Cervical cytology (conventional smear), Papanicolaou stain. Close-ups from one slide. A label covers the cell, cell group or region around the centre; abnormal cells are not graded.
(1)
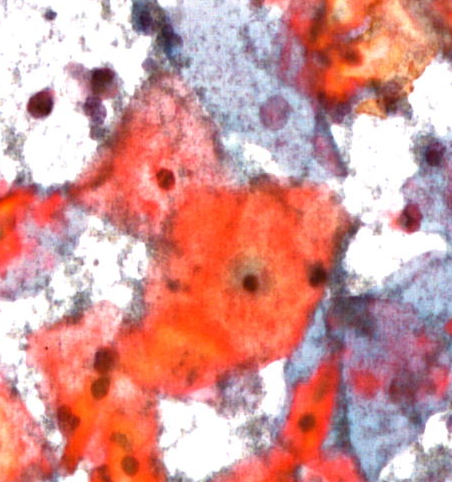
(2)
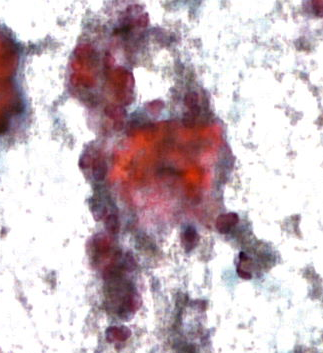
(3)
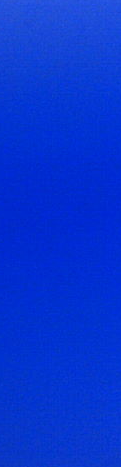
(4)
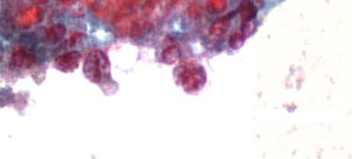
Image 1: normal, NILM
Image 2: not interpretable
Image 3: not interpretable
Image 4: not interpretable